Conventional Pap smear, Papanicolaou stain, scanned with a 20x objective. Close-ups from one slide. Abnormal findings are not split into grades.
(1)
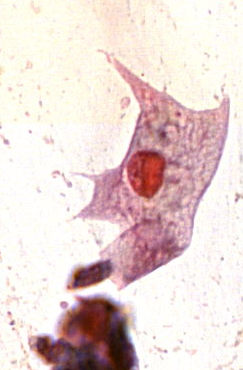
Screening result: abnormal cells (epithelial cell abnormality)
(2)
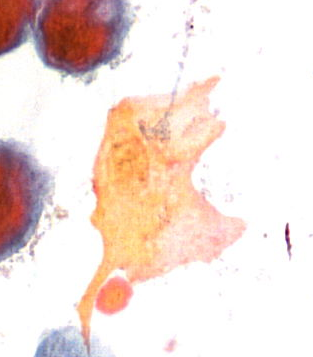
Screening result: abnormal cells (epithelial cell abnormality)
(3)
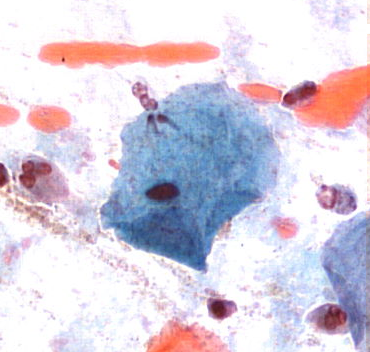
Screening result: negative for intraepithelial lesion or malignancy (NILM)
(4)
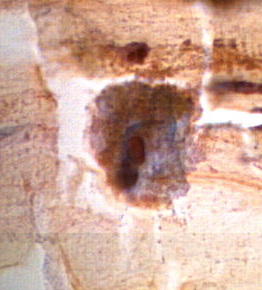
Screening result: negative for intraepithelial lesion or malignancy (NILM)
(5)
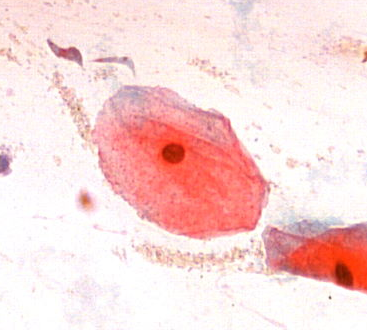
Screening result: negative for intraepithelial lesion or malignancy (NILM)
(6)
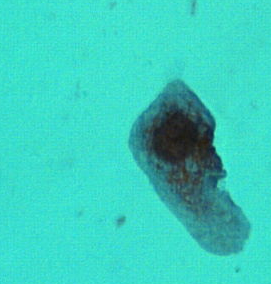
Screening result: abnormal cells (epithelial cell abnormality)